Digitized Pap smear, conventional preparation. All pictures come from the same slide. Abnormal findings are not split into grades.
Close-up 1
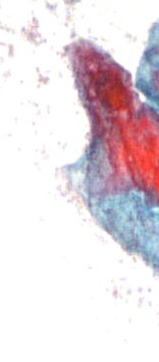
Abnormal epithelial cells.
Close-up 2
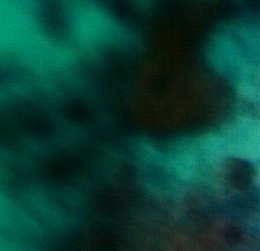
Seen here: unsuitable for assessment.